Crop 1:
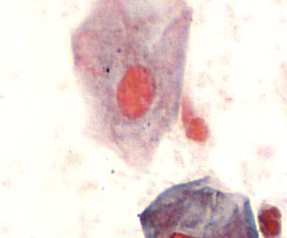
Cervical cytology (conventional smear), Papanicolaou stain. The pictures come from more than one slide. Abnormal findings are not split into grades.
{"screening_result": "normal cells (NILM)"}
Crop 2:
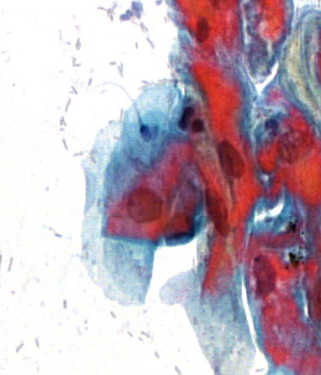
{"screening_result": "normal cells (NILM)"}
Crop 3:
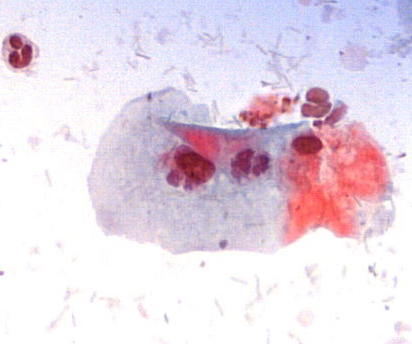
{"screening_result": "normal cells (NILM)"}